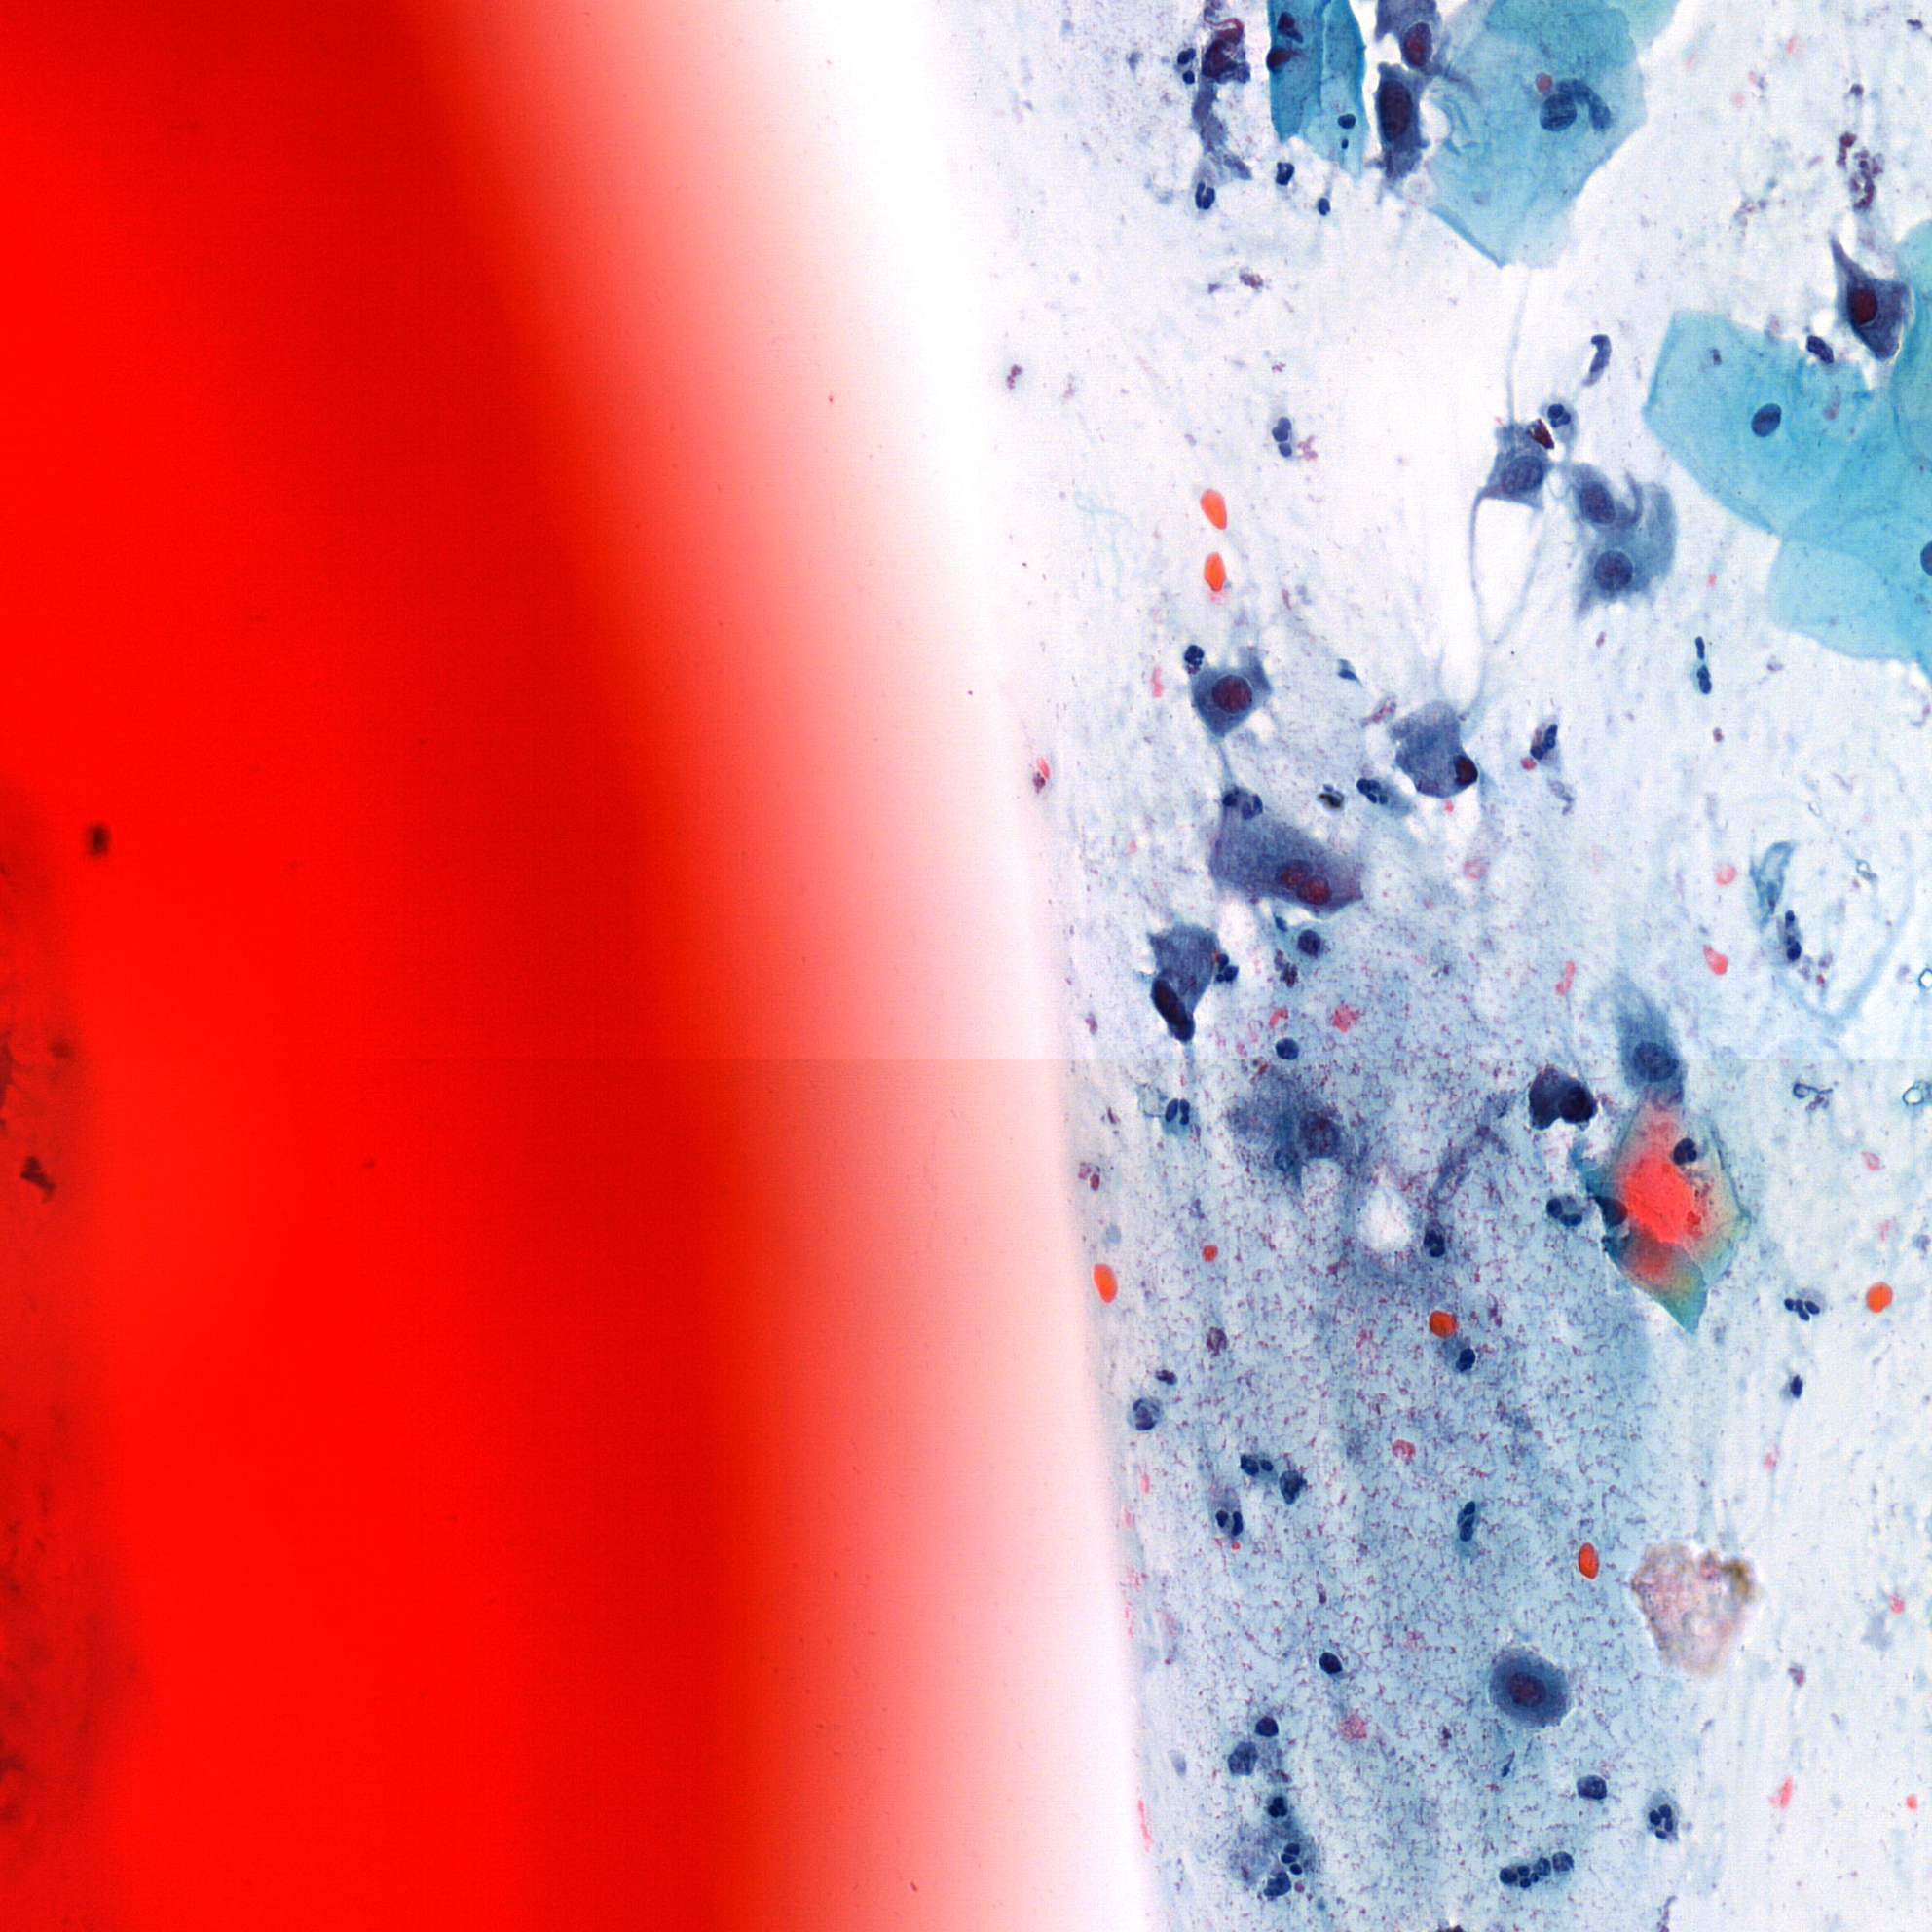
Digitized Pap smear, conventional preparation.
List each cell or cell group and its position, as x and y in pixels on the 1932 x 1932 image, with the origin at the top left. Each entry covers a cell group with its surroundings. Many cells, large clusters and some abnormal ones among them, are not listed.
No epithelial abnormality (NILM): x=1887, y=306; x=1742, y=486; x=1225, y=720; x=1430, y=753; x=1257, y=849; x=1550, y=1651